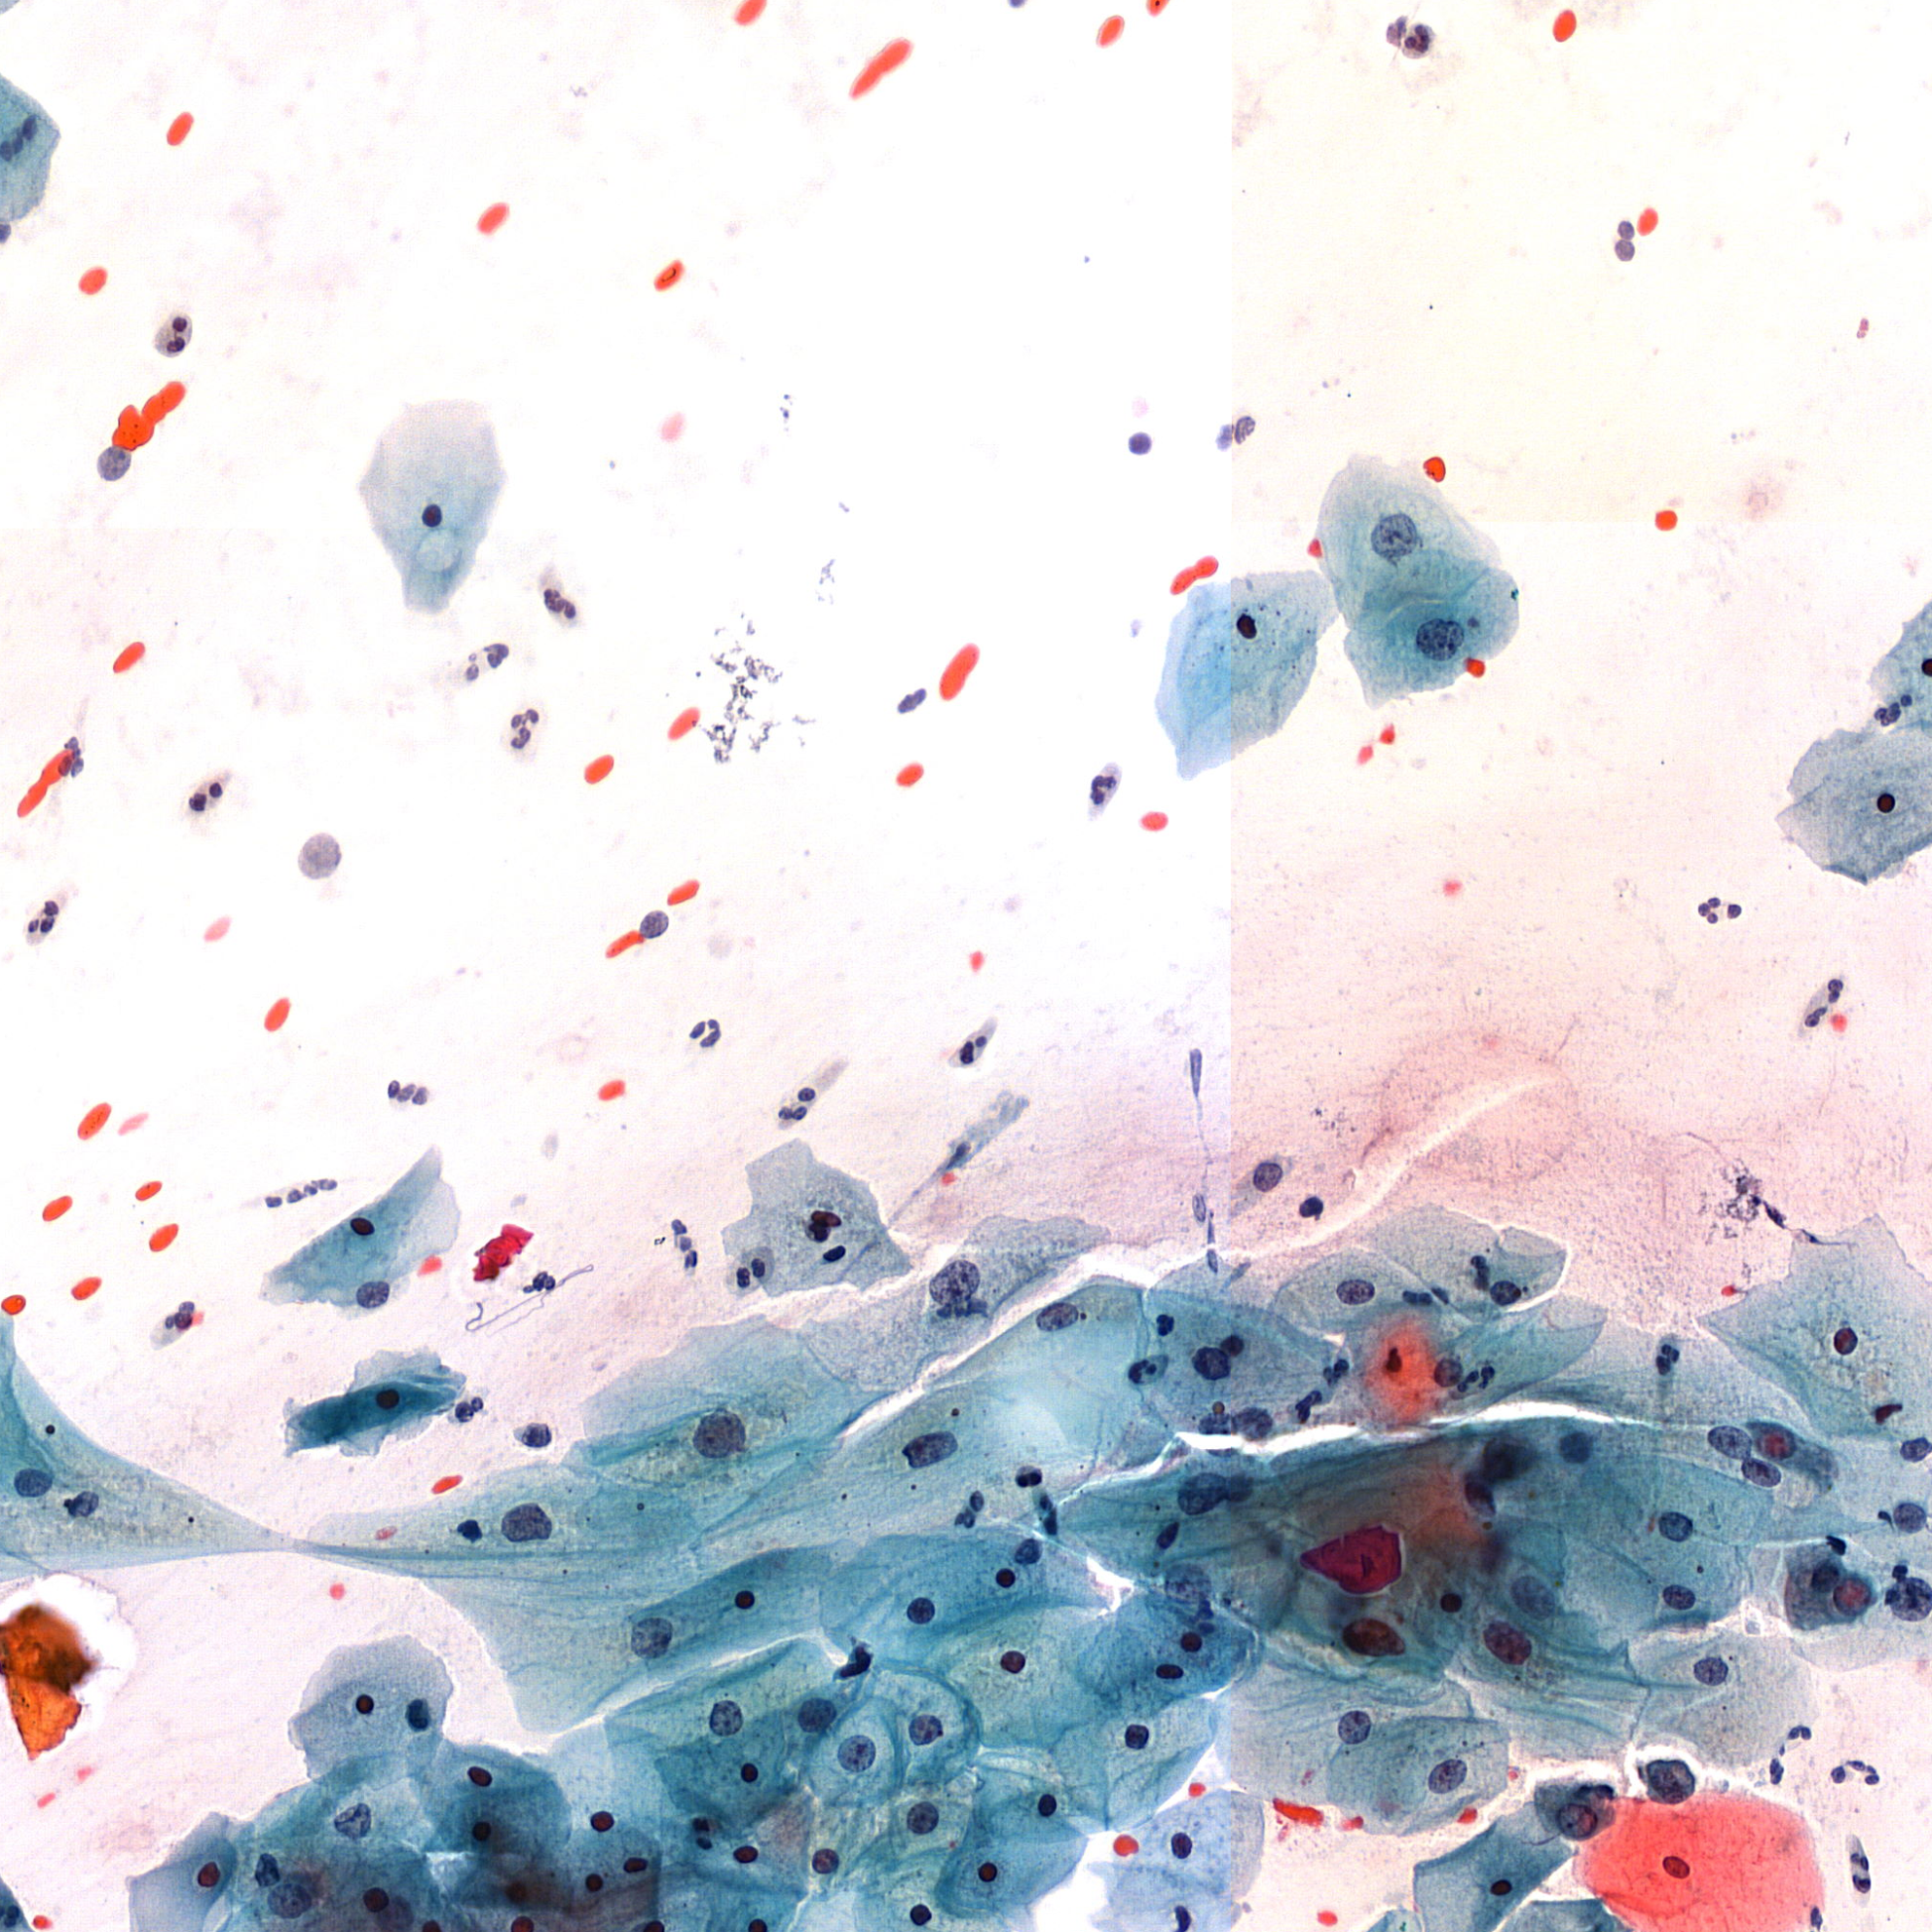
Digitized Pap smear, conventional preparation.
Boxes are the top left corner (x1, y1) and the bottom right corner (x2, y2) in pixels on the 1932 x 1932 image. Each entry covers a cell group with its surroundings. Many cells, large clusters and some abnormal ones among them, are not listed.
1. Epithelial cell abnormality: x1=1244, y1=395, x2=1597, y2=781
2. No epithelial abnormality (NILM): x1=823, y1=1641, x2=1033, y2=1859
3. No epithelial abnormality (NILM): x1=1488, y1=1708, x2=1899, y2=1932